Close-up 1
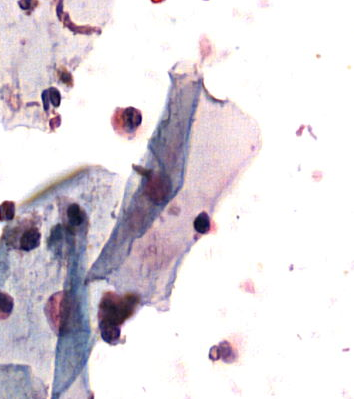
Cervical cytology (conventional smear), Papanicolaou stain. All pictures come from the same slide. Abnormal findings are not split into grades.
Screening result: normal, NILM
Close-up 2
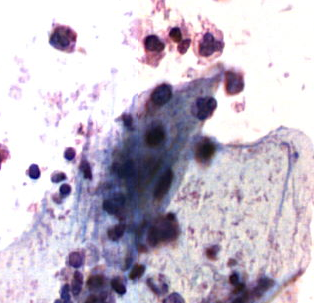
Screening result: normal, NILM
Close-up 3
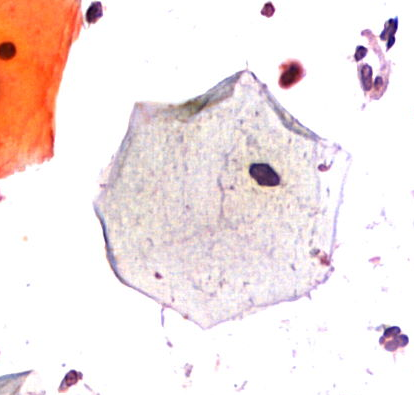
Screening result: normal, NILM
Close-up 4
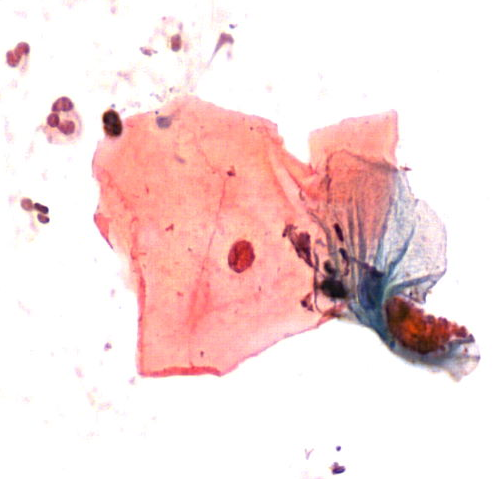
Screening result: normal, NILM
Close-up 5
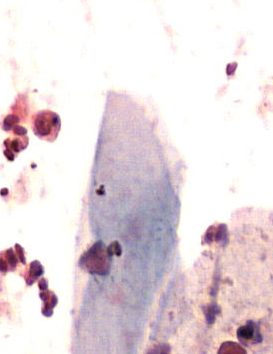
Screening result: normal, NILM
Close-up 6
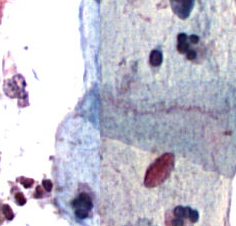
Screening result: normal, NILM